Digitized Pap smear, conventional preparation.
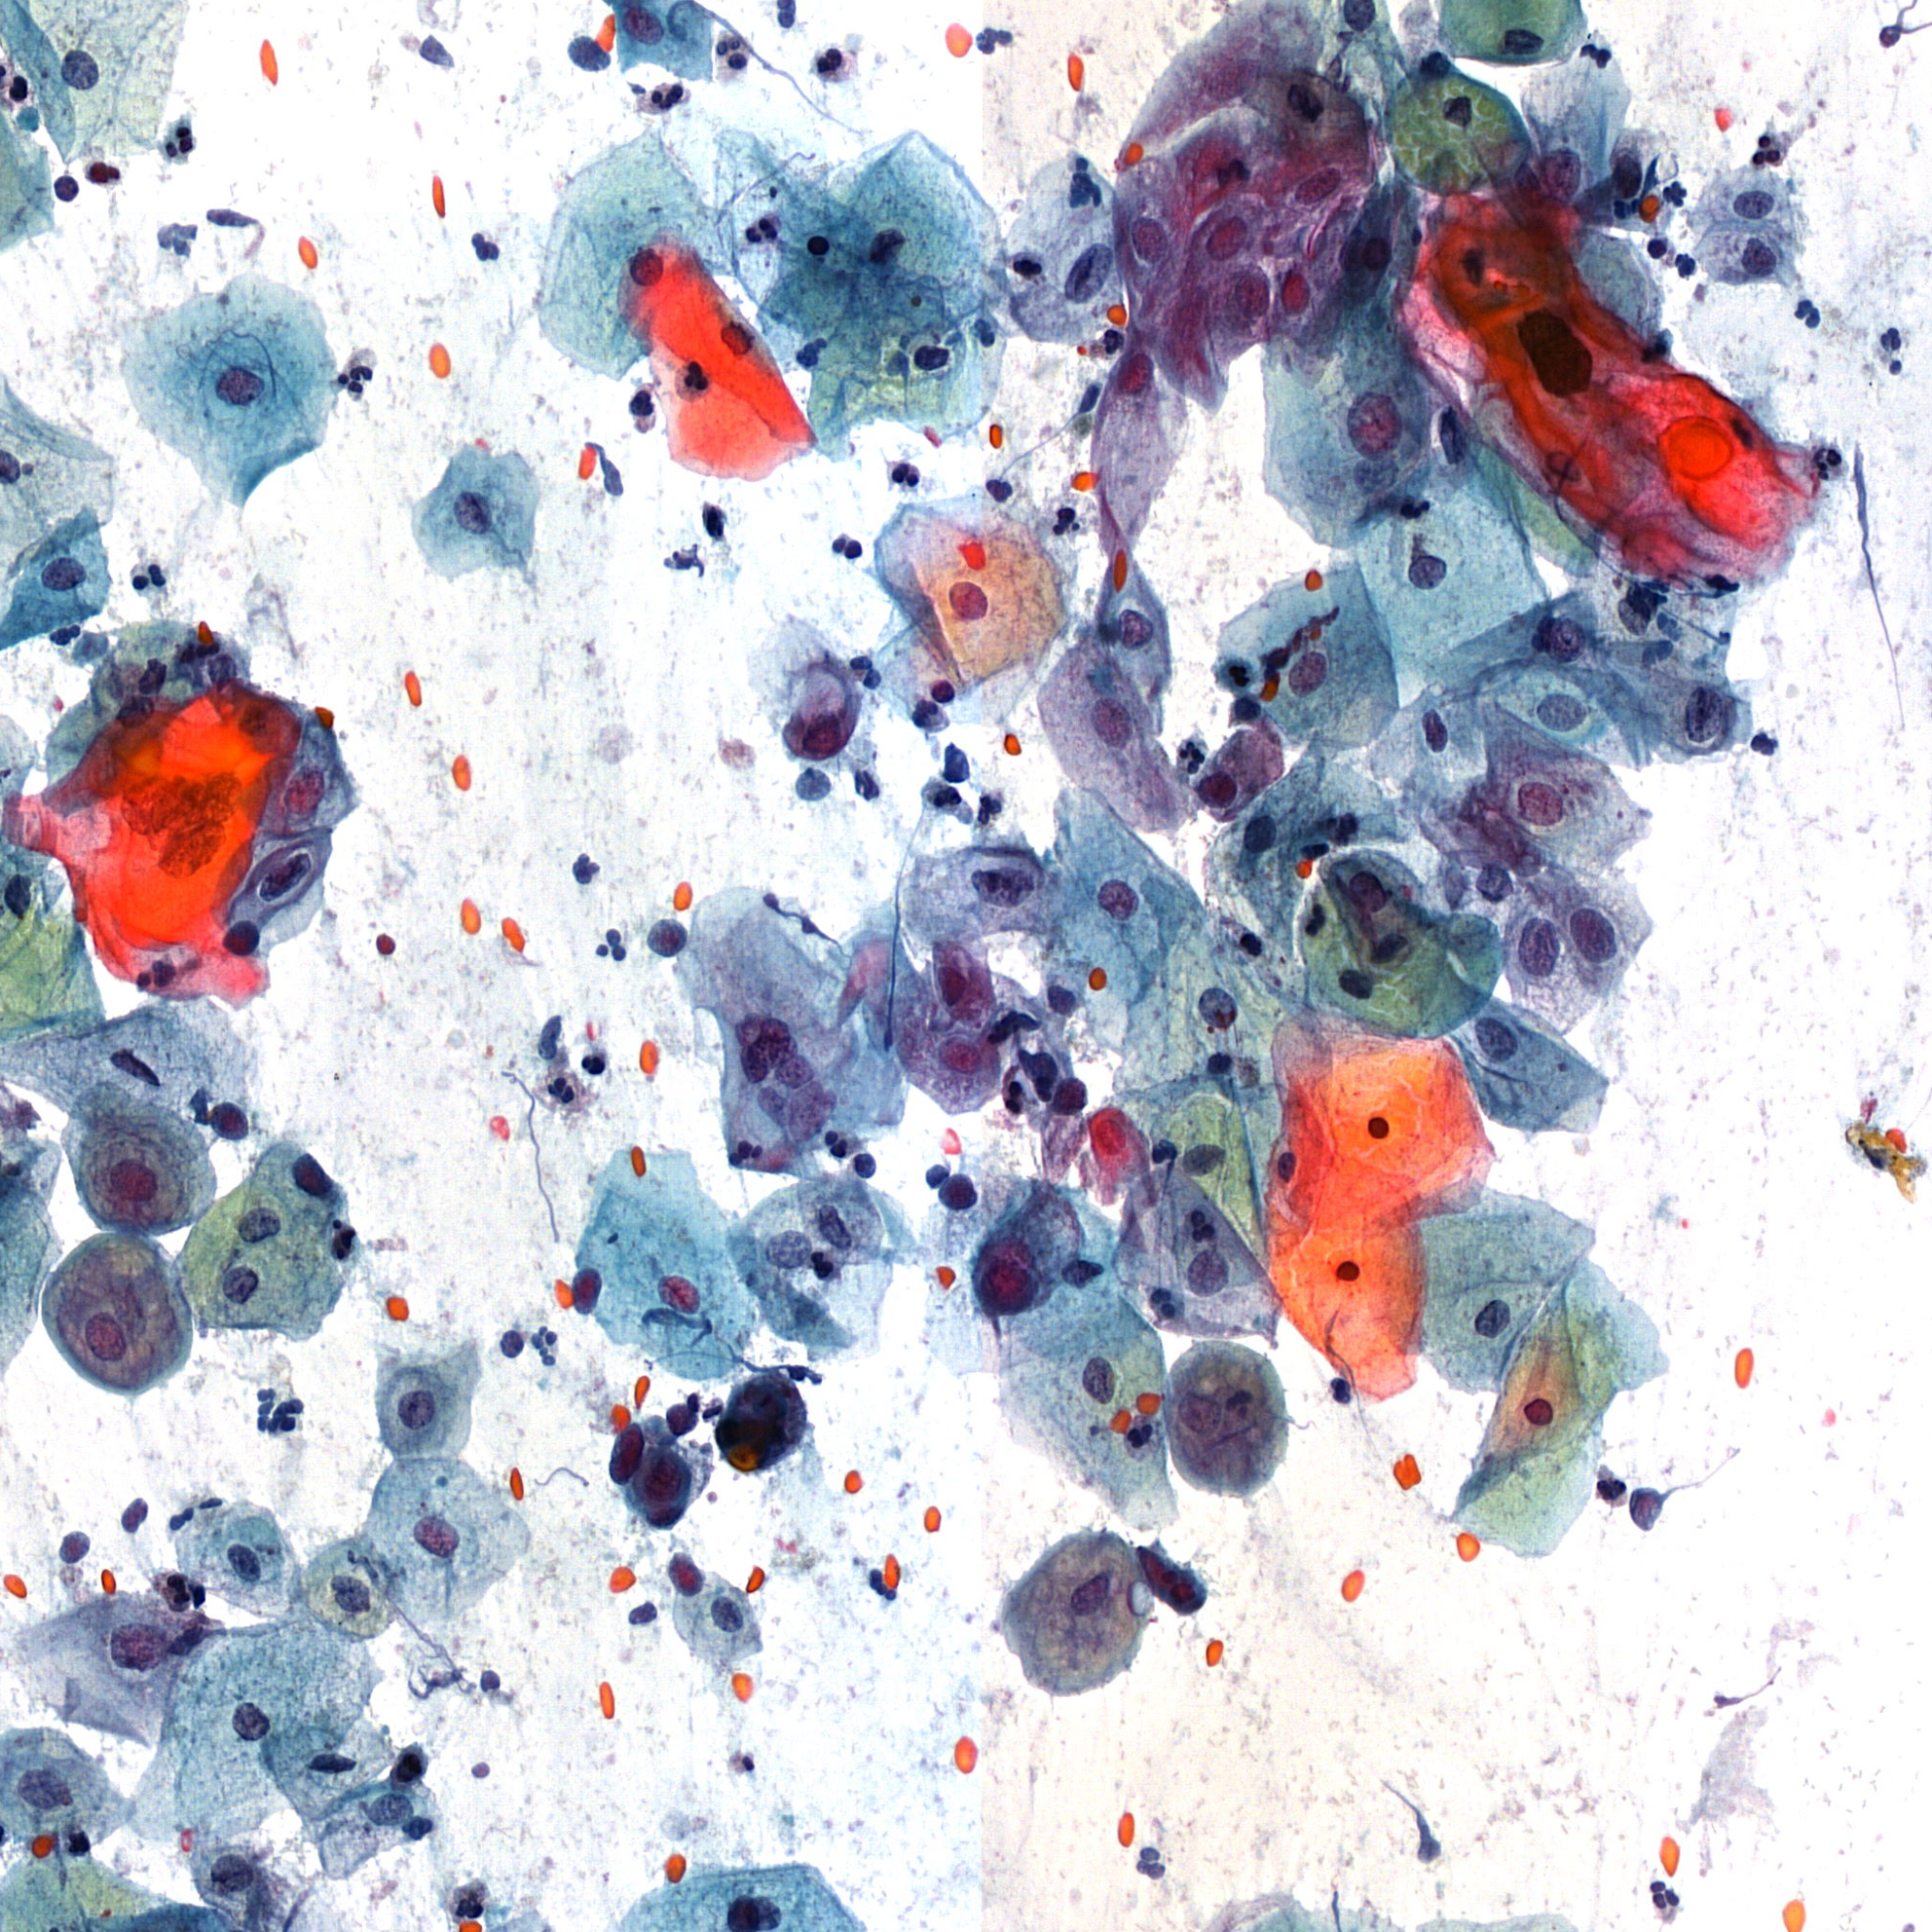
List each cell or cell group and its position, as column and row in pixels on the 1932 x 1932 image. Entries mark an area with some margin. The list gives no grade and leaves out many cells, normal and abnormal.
Abnormal epithelial cells: column 1752, row 231; column 1675, row 710; column 187, row 833; column 947, row 881; column 820, row 1025; column 47, row 1812
Negative for intraepithelial lesion or malignancy (NILM): column 1511, row 29; column 673, row 34; column 25, row 179; column 232, row 387; column 5, row 489; column 476, row 507; column 50, row 582; column 1598, row 819; column 1078, row 1615; column 742, row 1642